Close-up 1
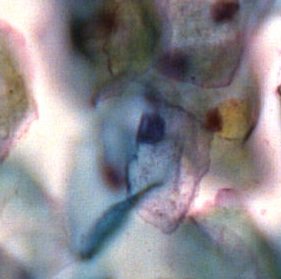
Papanicolaou-stained cervical smear.
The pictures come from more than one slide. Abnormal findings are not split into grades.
Classified as normal cells (NILM).
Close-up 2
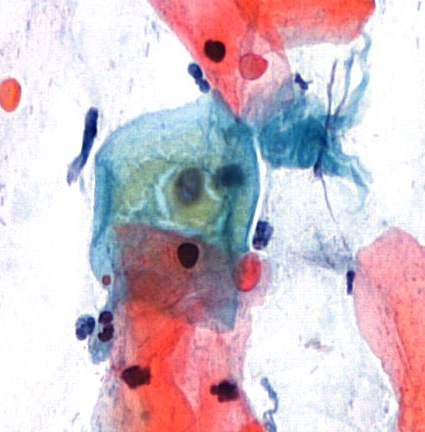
Seen here: normal cells (NILM).
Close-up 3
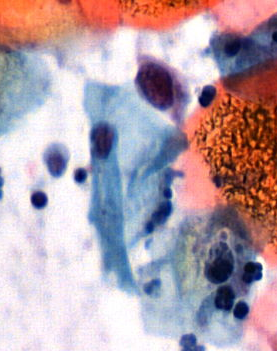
Interpretation: normal cells (NILM).